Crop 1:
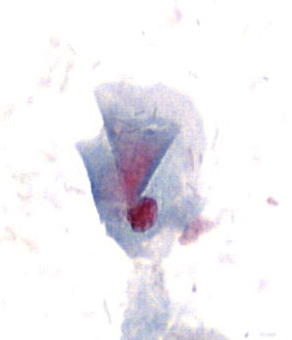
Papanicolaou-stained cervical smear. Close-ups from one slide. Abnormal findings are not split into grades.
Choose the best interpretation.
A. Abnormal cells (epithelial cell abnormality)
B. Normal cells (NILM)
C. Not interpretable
B. Normal cells (NILM)
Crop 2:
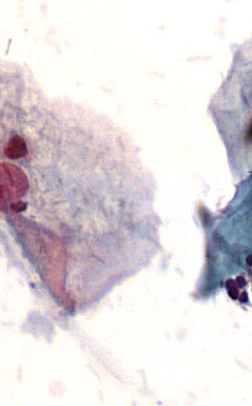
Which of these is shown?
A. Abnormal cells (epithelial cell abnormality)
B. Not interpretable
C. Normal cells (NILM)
B. Not interpretable
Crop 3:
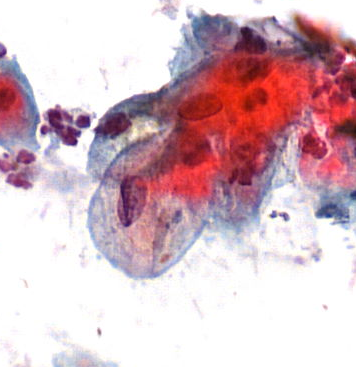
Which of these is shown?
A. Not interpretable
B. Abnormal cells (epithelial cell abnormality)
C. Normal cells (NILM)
B. Abnormal cells (epithelial cell abnormality)